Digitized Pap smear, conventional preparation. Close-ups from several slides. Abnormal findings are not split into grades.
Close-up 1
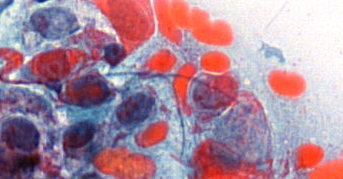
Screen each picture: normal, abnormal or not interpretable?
Seen here: abnormal epithelial cells.
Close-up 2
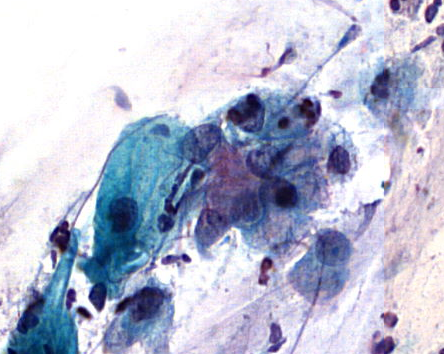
Read as normal cells (NILM).
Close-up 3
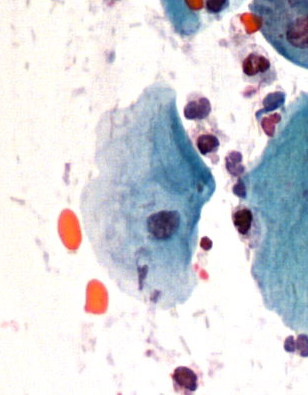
Seen here: normal cells (NILM).
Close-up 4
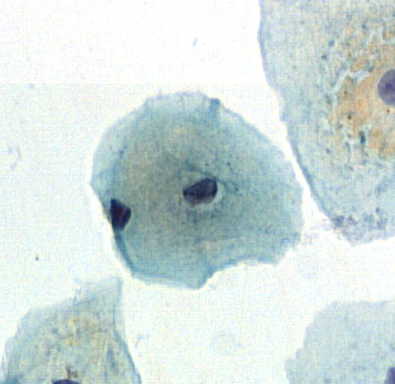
Normal cells (NILM).